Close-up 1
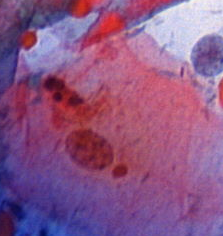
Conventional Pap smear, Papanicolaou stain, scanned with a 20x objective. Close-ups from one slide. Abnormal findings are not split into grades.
Screening result: normal, NILM
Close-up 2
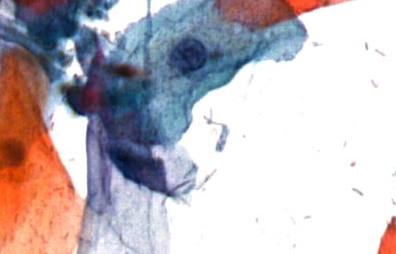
Screening result: normal, NILM
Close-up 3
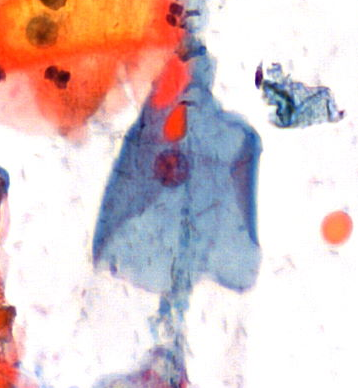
Screening result: normal, NILM
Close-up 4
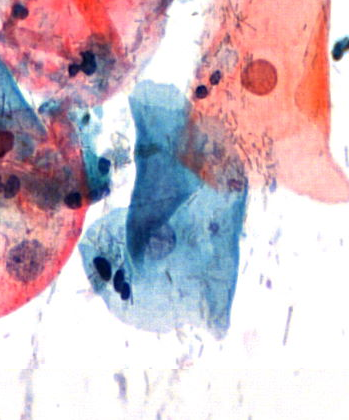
Screening result: normal, NILM
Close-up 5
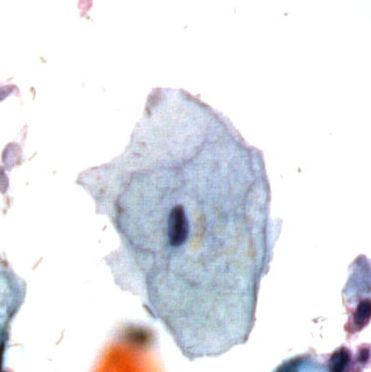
Screening result: normal, NILM